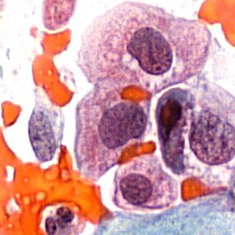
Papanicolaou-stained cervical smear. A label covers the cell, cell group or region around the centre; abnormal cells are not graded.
Interpretation: epithelial cell abnormality.